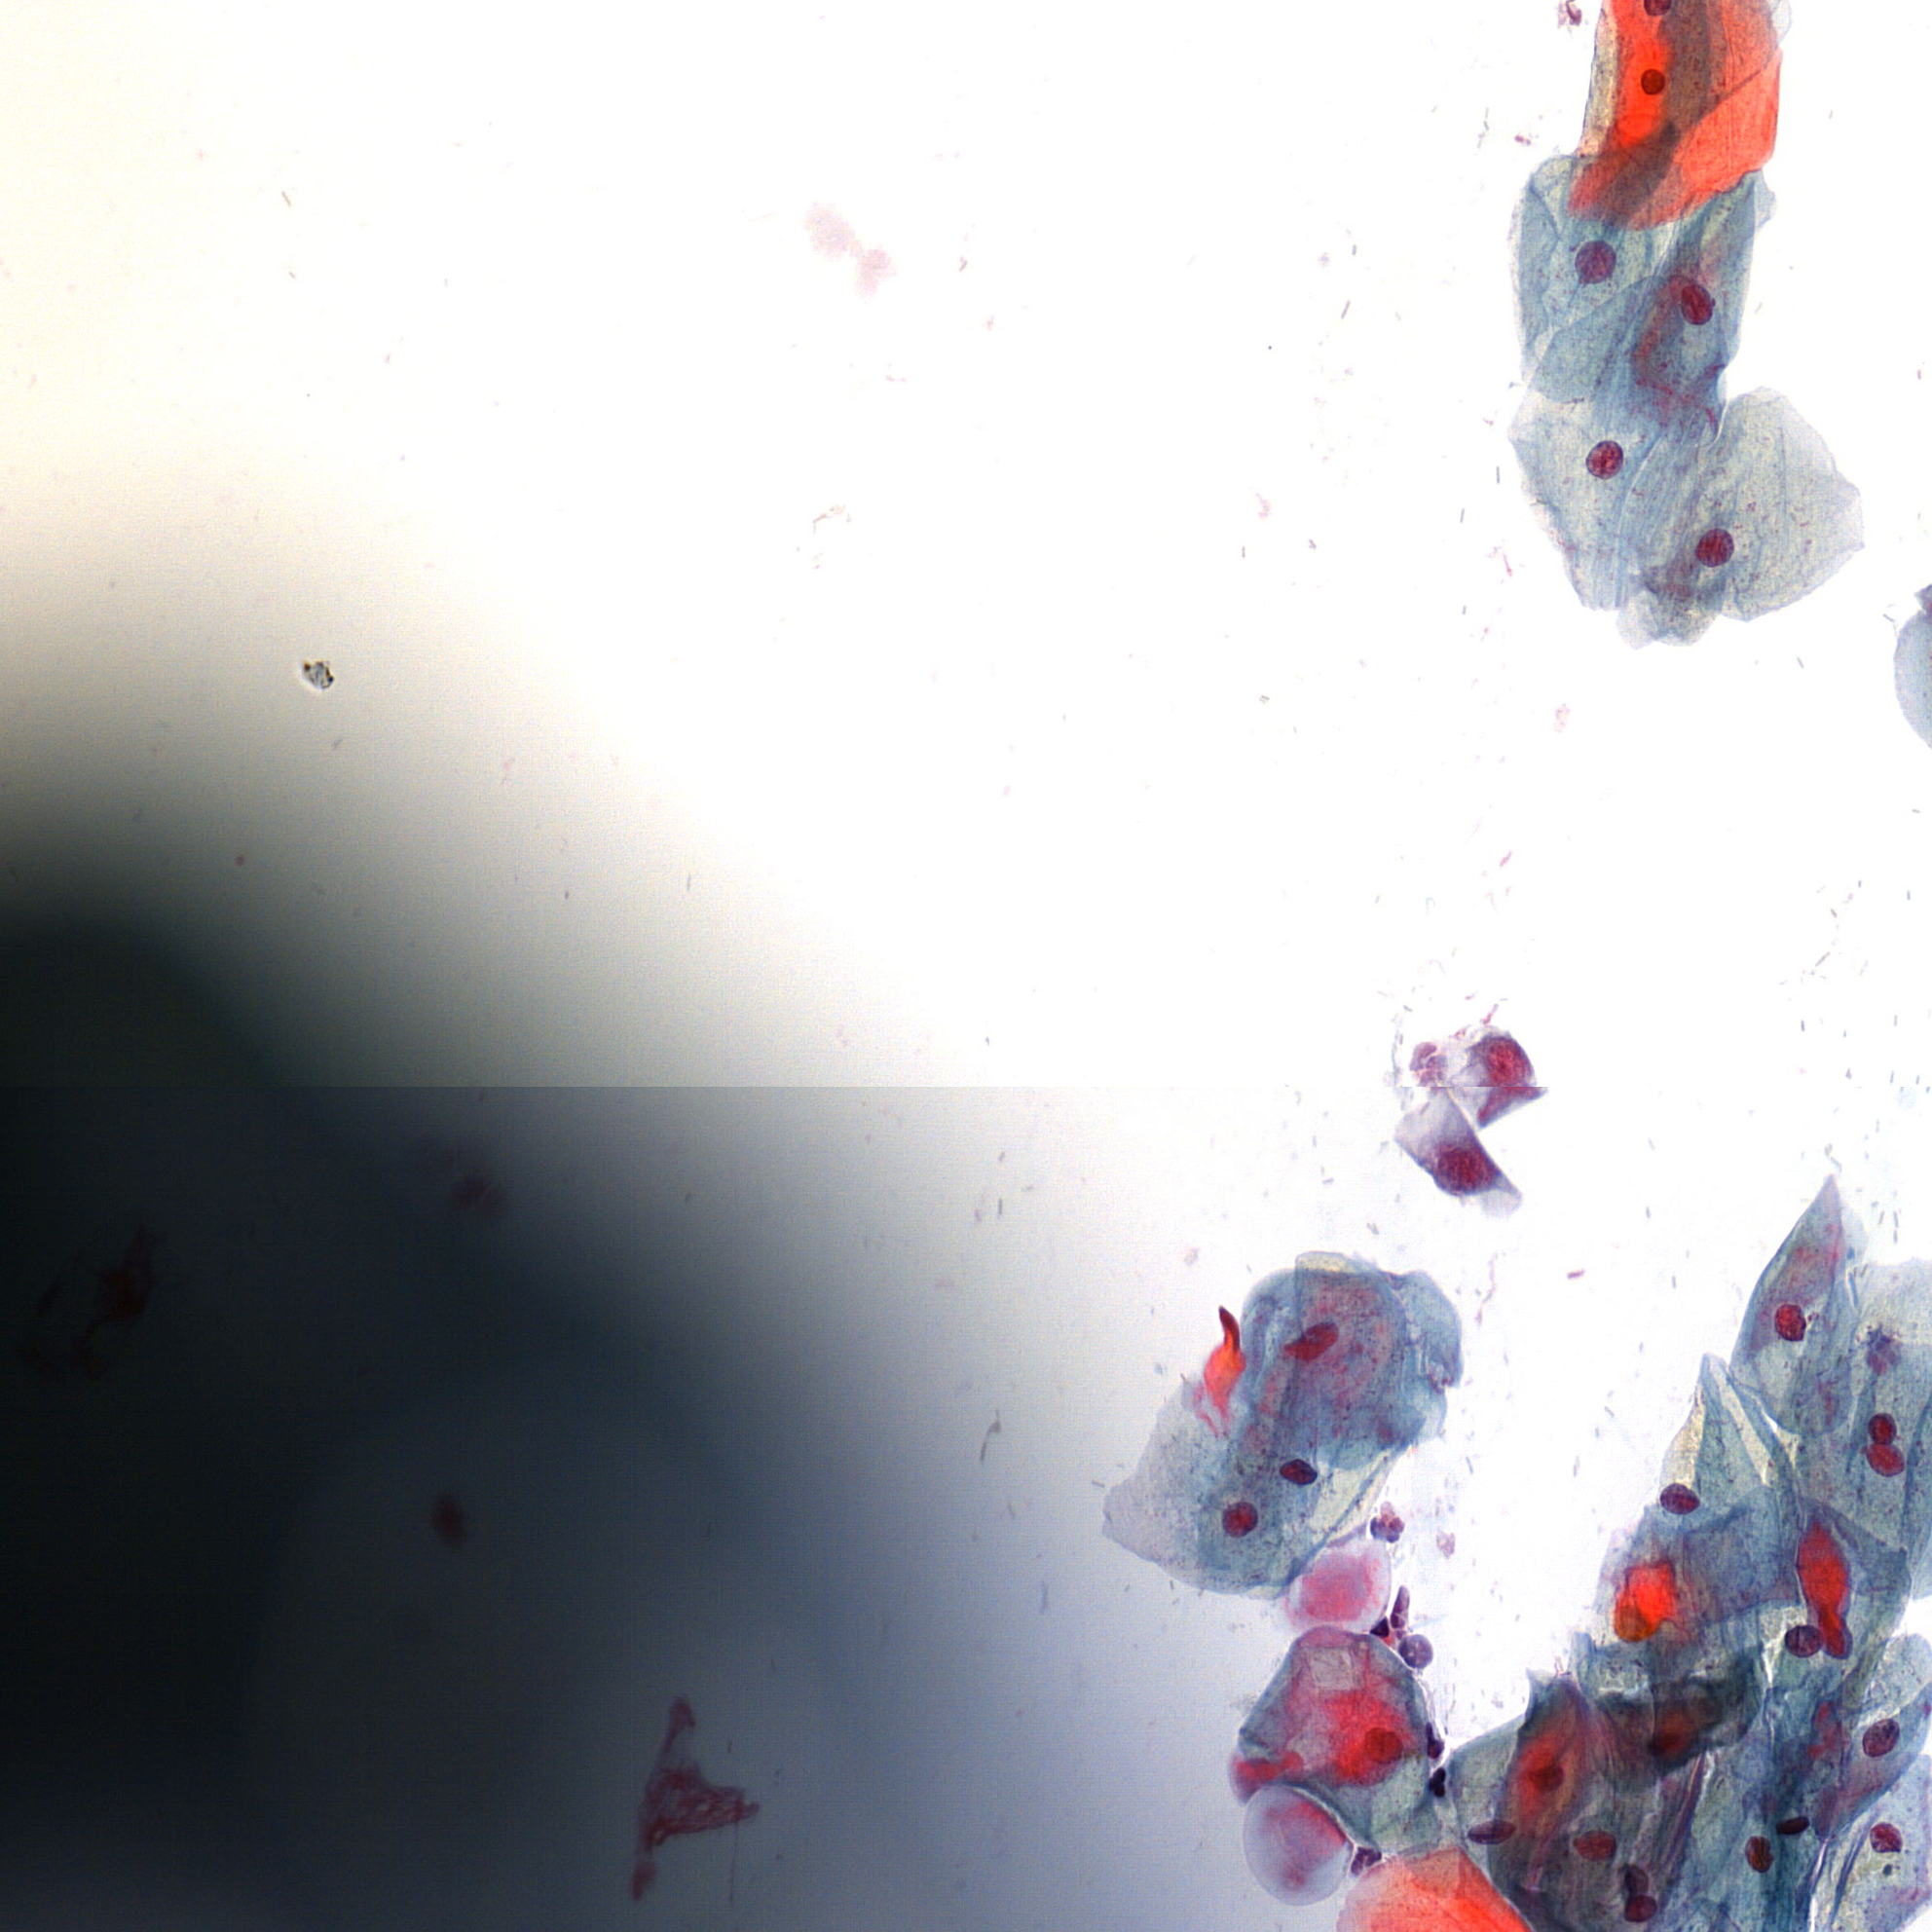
Papanicolaou-stained cervical smear.
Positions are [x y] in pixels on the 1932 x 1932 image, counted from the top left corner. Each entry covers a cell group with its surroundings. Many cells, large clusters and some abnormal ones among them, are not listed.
No epithelial abnormality (NILM): [1694 128]; [1814 1322]; [1462 1902]
Not interpretable: [508 1137]